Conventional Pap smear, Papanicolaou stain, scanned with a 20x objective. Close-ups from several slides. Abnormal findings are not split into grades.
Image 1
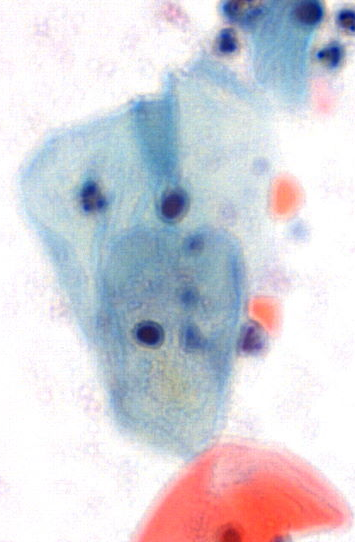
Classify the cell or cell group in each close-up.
Not suitable for evaluation.
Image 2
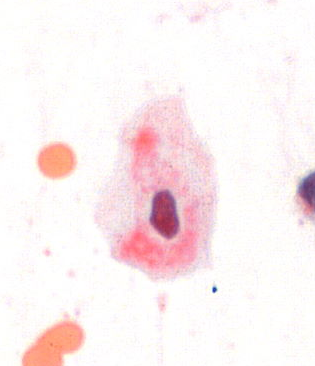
Epithelial cell abnormality.
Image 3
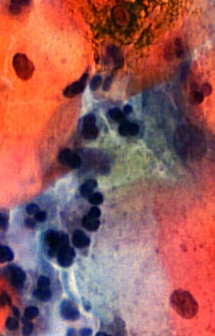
Interpretation: no epithelial abnormality (NILM).
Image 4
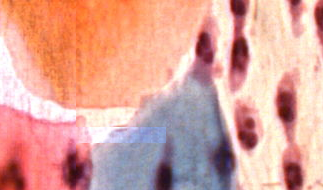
Seen here: not suitable for evaluation.